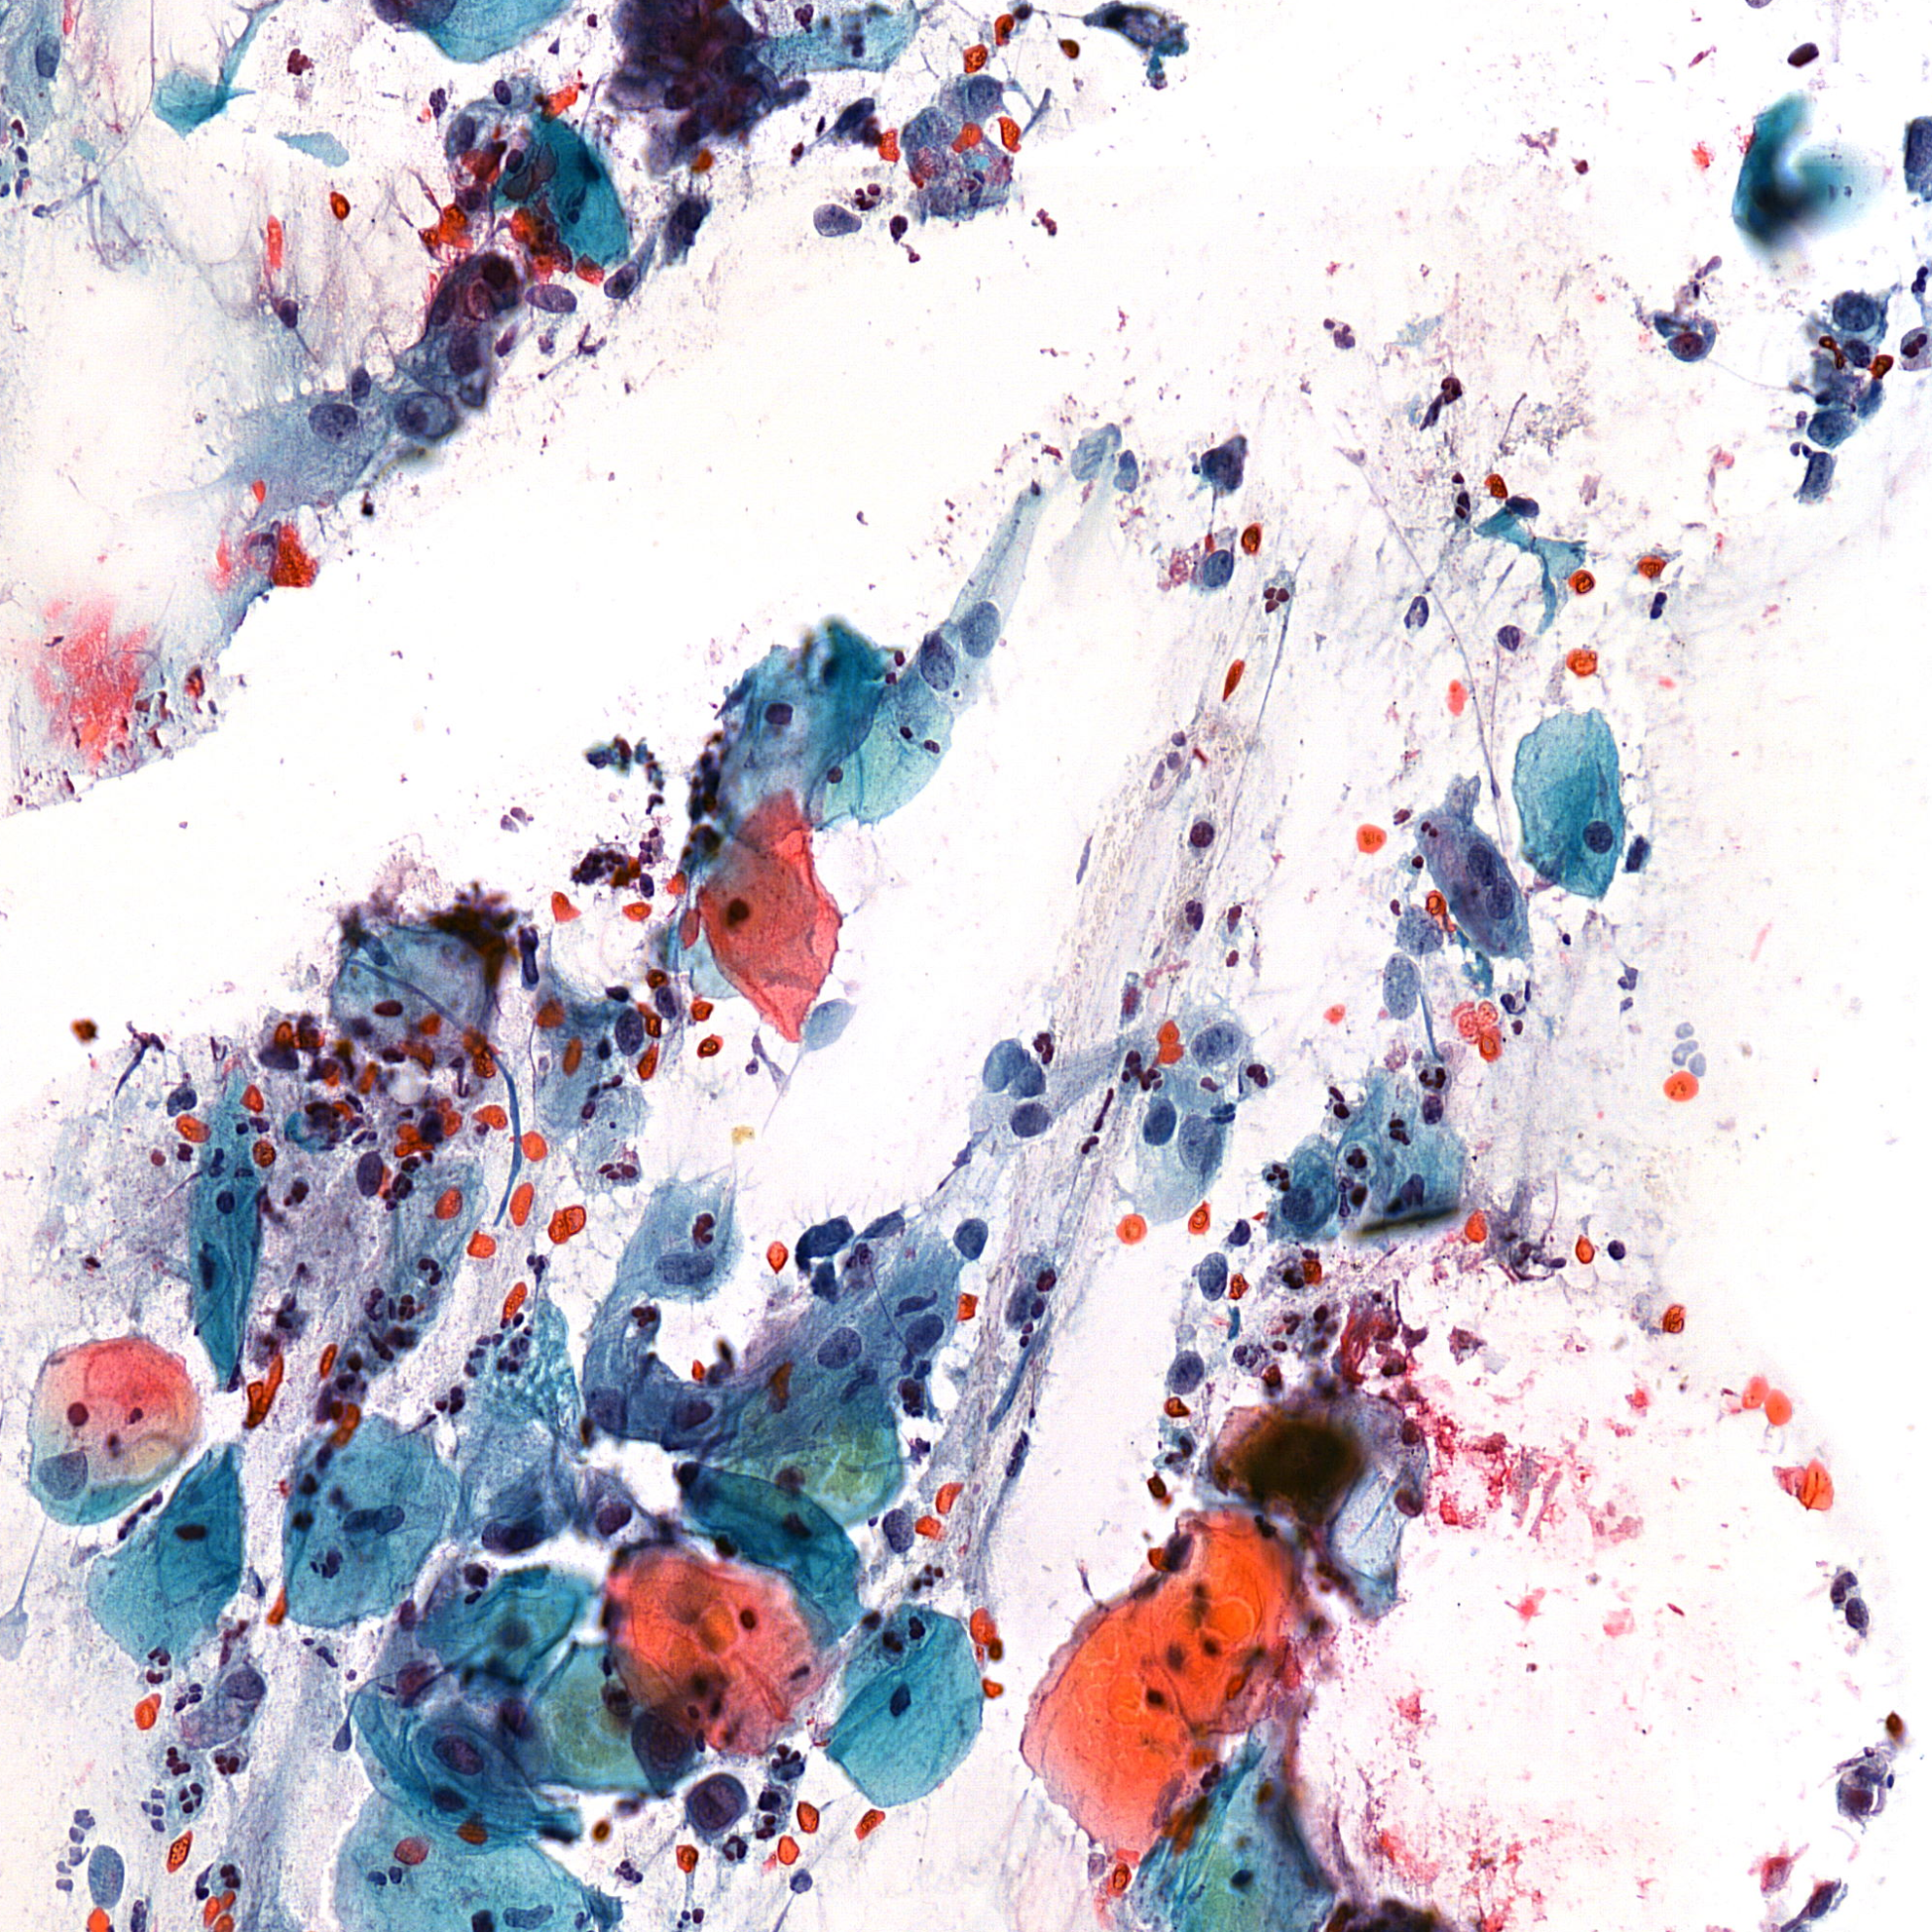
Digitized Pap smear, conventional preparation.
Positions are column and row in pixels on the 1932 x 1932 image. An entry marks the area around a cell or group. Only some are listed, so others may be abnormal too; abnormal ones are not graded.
Normal, NILM: column 1879, row 389; column 1562, row 800; column 435, row 968; column 1372, row 1158; column 216, row 1227; column 905, row 1716
Not interpretable: column 490, row 19; column 960, row 158; column 565, row 199; column 77, row 688; column 212, row 1719; column 1068, row 1920